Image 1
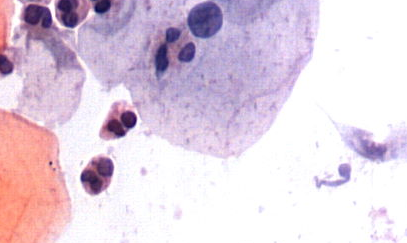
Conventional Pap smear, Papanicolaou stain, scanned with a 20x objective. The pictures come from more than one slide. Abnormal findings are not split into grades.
Screening result: normal, NILM
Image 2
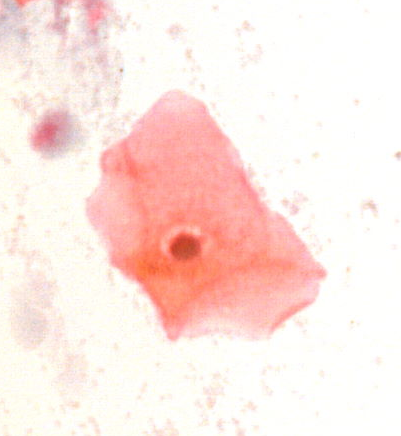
Screening result: normal, NILM